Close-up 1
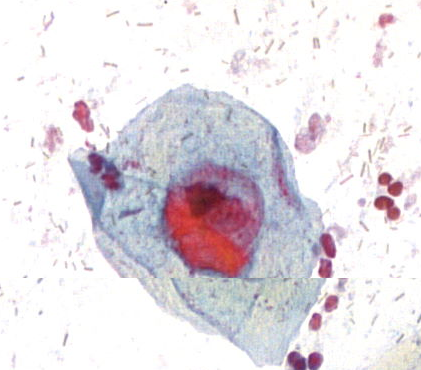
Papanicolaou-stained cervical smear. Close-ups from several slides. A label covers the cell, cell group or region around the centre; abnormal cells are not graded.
Read as unsuitable for assessment.
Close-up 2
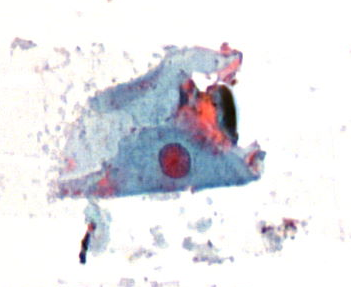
Normal, NILM.
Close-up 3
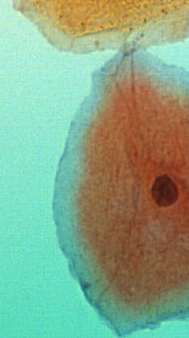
Interpretation: normal, NILM.
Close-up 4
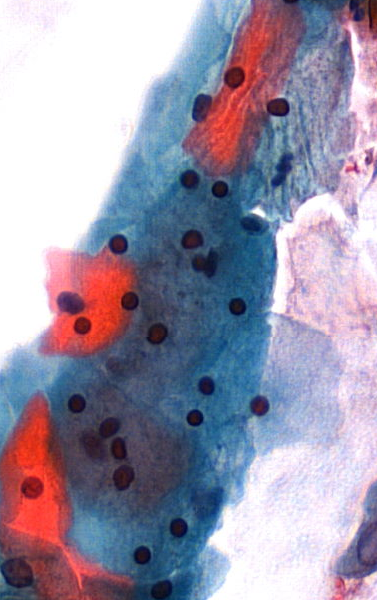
Seen here: normal, NILM.